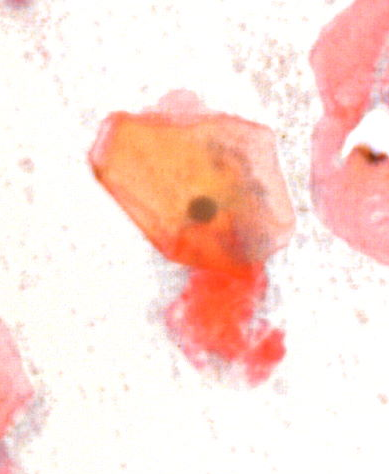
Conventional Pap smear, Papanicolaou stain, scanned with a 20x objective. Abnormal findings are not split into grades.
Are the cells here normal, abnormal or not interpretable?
Classified as normal cells (NILM).